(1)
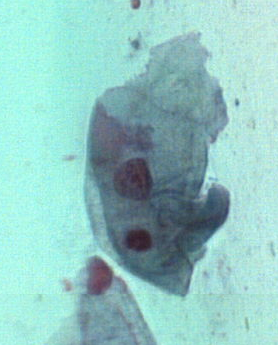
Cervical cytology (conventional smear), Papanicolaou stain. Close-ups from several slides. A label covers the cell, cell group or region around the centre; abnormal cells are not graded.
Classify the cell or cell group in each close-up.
Read as normal, NILM.
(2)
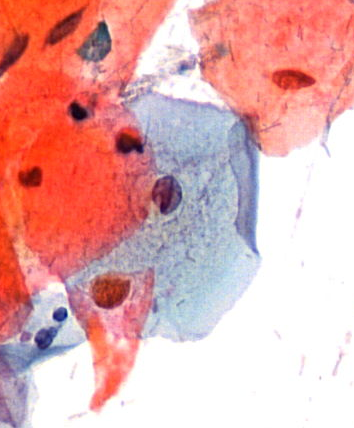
Classified as normal, NILM.
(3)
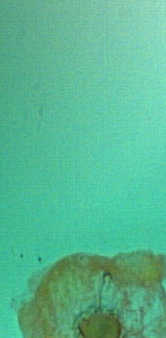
Seen here: unsuitable for assessment.
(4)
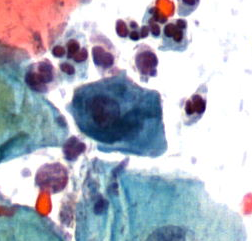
Classified as epithelial cell abnormality.
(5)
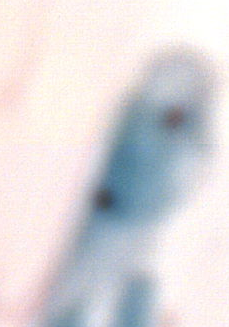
Read as unsuitable for assessment.
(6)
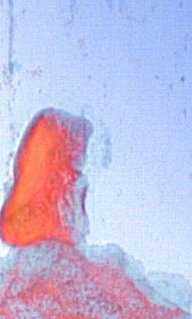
Seen here: unsuitable for assessment.
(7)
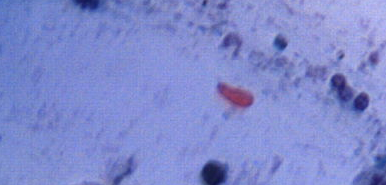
Unsuitable for assessment.
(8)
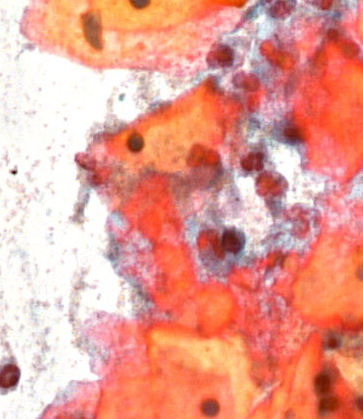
Classified as normal, NILM.